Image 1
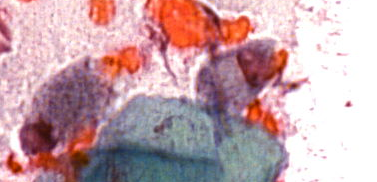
Conventional Pap smear, Papanicolaou stain, scanned with a 20x objective.
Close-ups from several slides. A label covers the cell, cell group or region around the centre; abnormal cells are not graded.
Classified as not suitable for evaluation.
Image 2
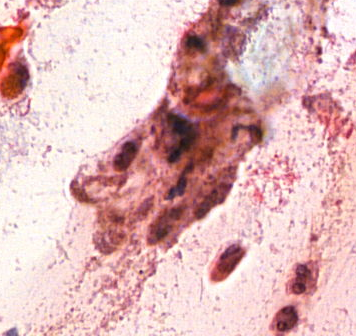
Classified as not suitable for evaluation.
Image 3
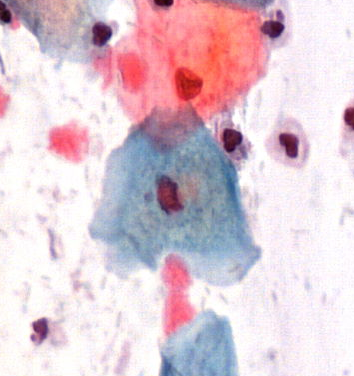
Seen here: normal, NILM.
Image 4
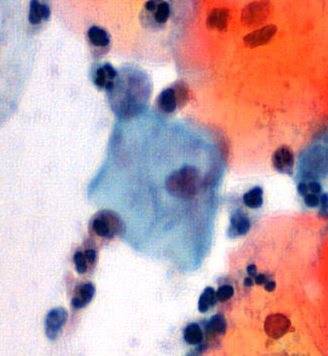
Interpretation: normal, NILM.